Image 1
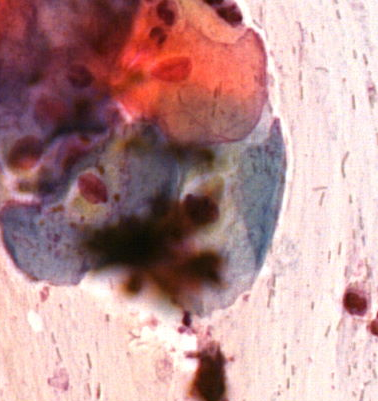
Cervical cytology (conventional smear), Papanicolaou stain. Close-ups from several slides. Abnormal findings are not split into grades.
{"screening_result": "not interpretable"}
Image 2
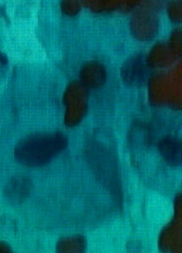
{"screening_result": "abnormal cells (epithelial cell abnormality)"}
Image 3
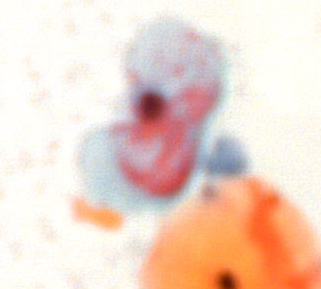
{"screening_result": "not interpretable"}
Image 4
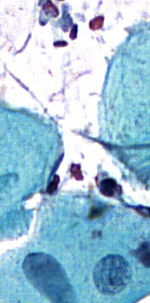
{"screening_result": "normal cells (NILM)"}
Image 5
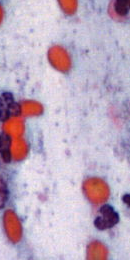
{"screening_result": "not interpretable"}